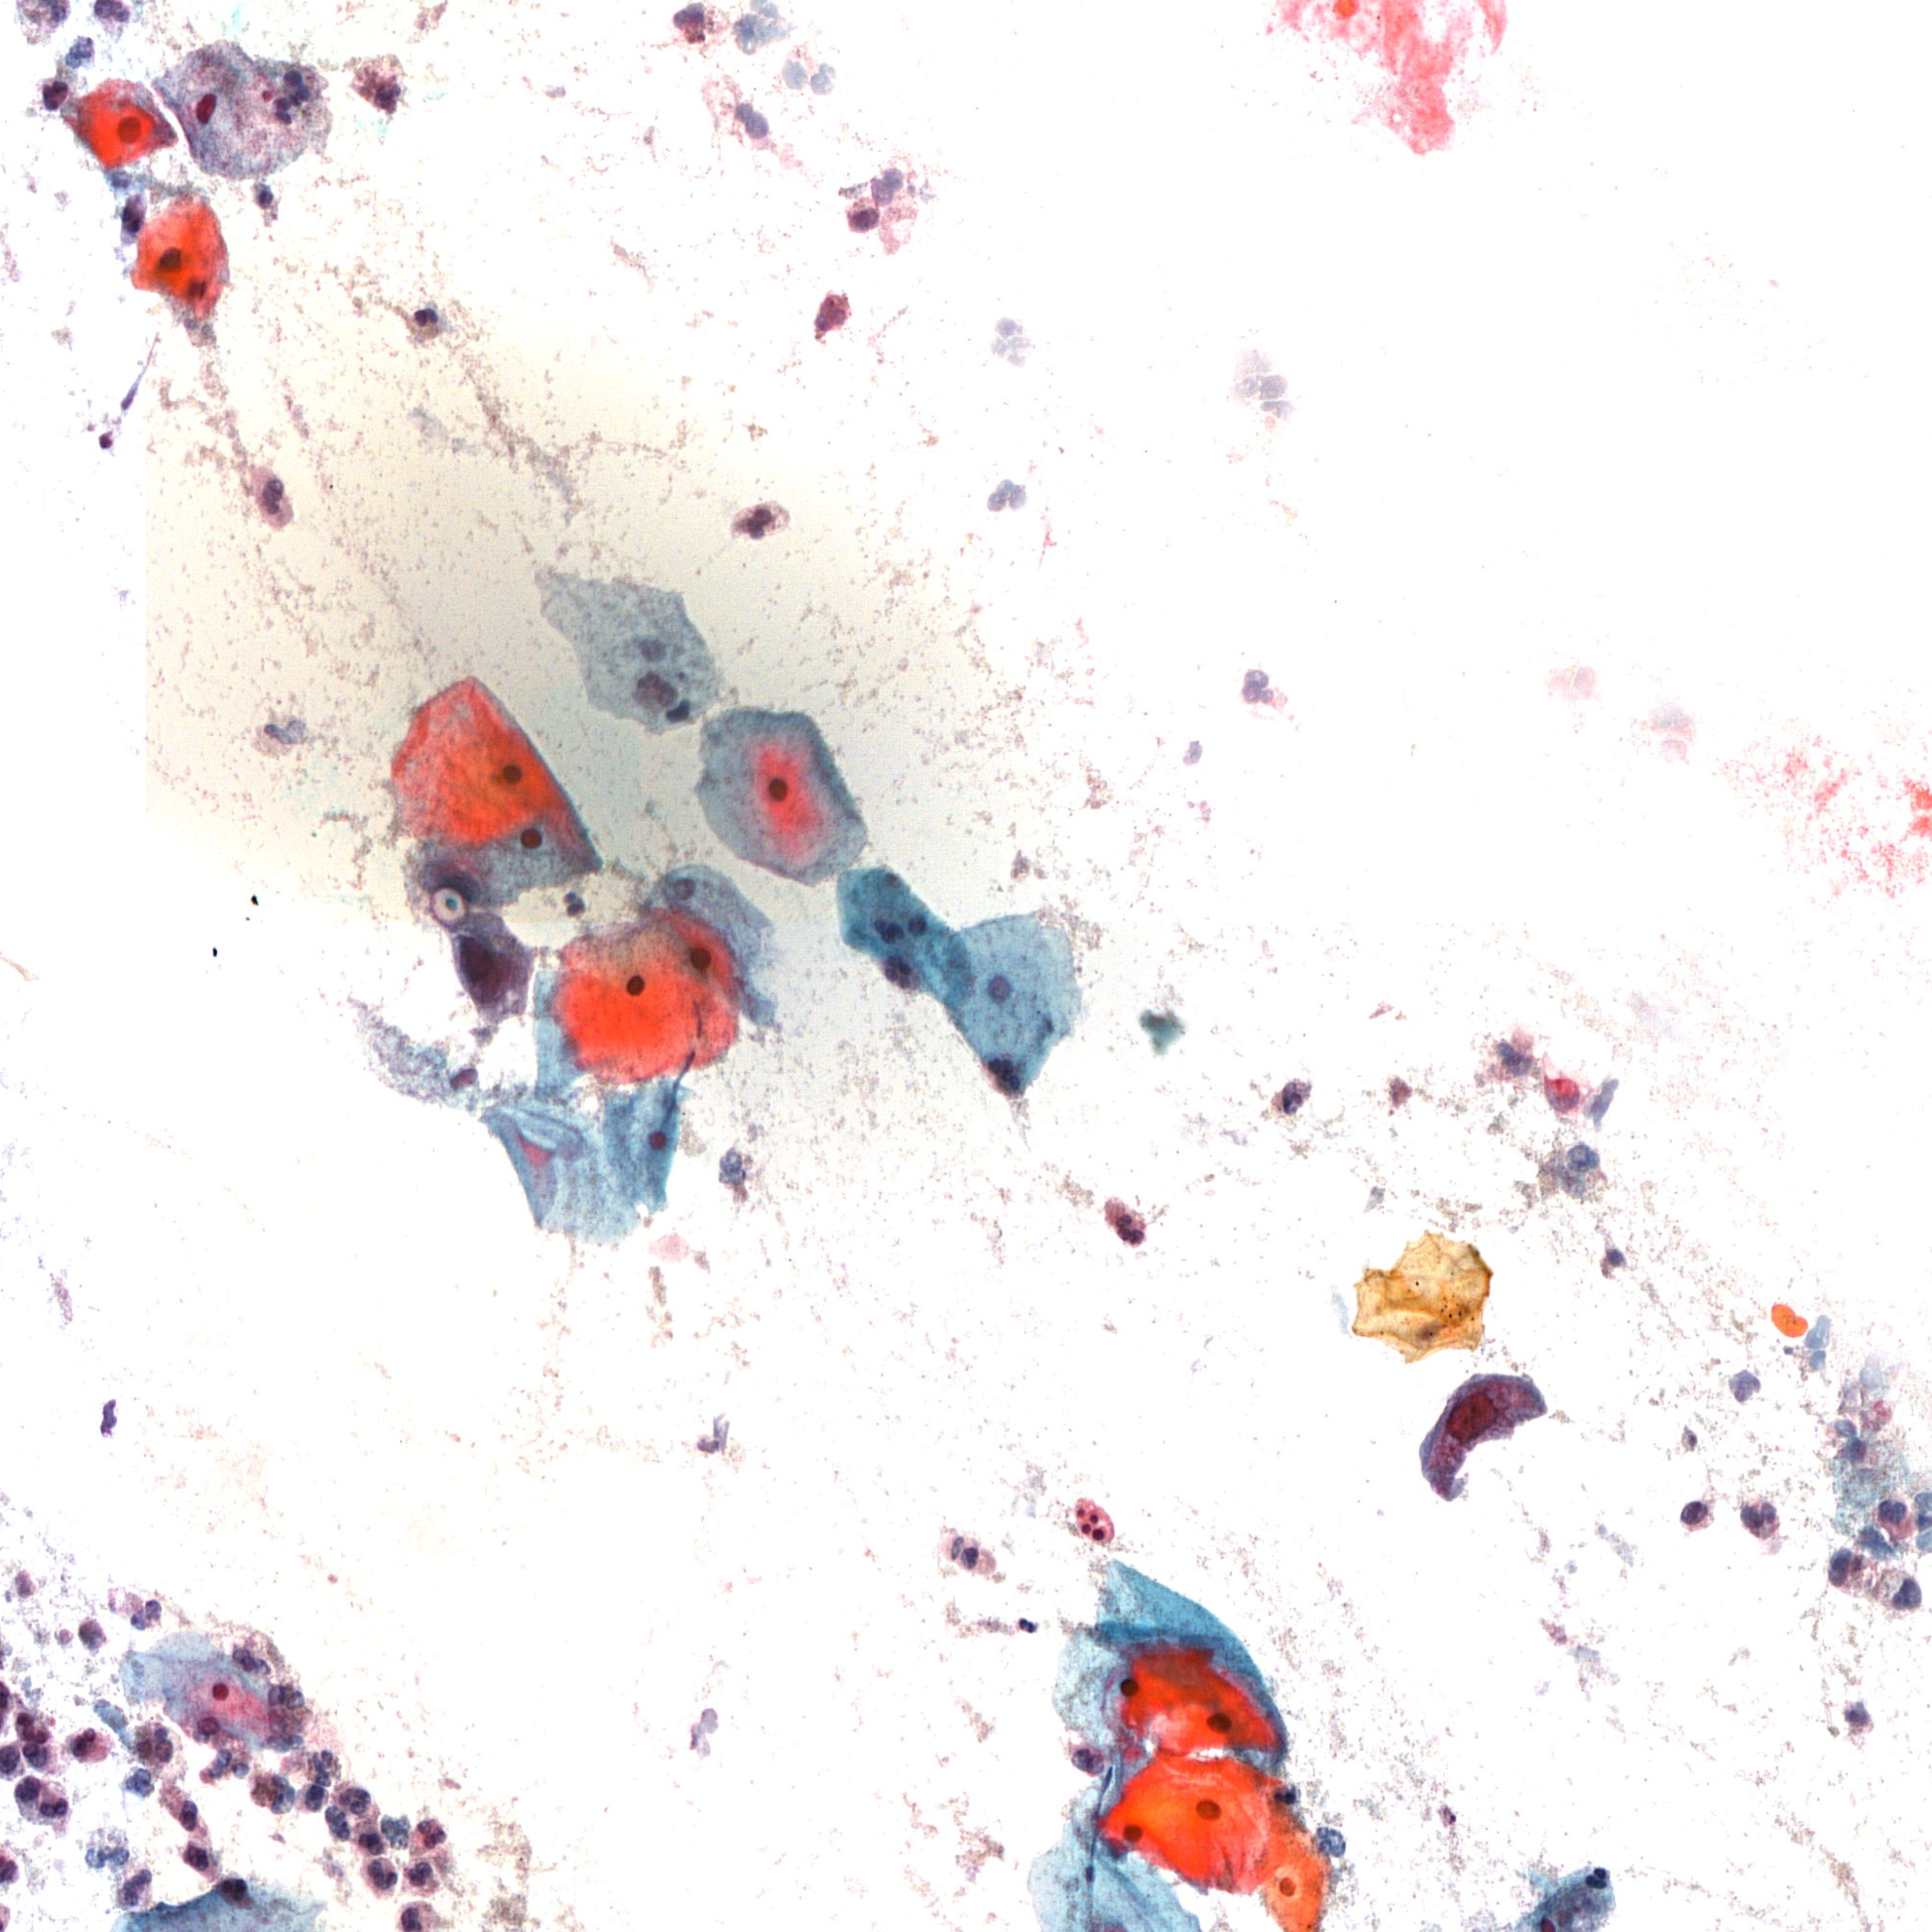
Conventional Pap smear, Papanicolaou stain, scanned with a 20x objective.
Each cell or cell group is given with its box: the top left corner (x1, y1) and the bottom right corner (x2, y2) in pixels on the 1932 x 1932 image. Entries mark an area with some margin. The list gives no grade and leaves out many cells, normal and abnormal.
Normal cells (NILM): x1=311, y1=624, x2=655, y2=930; x1=756, y1=779, x2=1164, y2=1174; x1=947, y1=1765, x2=1279, y2=1932
Unsuitable for assessment: x1=1215, y1=0, x2=1527, y2=135